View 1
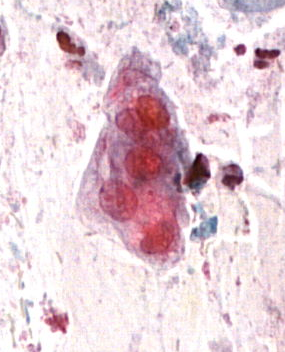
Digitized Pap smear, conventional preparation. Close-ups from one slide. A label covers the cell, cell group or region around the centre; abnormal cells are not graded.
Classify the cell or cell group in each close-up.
Interpretation: abnormal cells (epithelial cell abnormality).
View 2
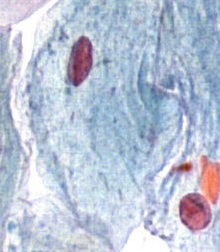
Seen here: negative for intraepithelial lesion or malignancy (NILM).
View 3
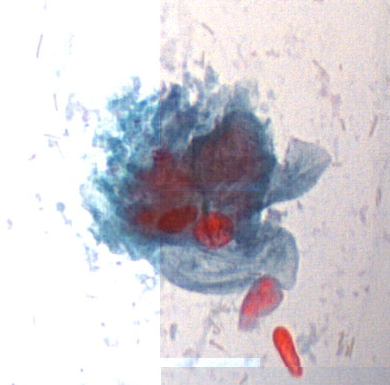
Negative for intraepithelial lesion or malignancy (NILM).
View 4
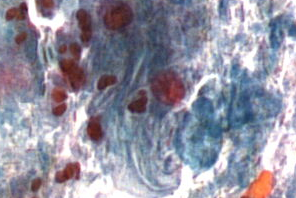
Interpretation: negative for intraepithelial lesion or malignancy (NILM).
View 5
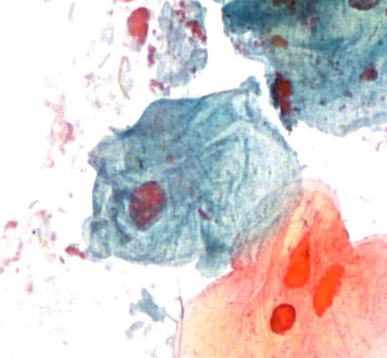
Read as negative for intraepithelial lesion or malignancy (NILM).
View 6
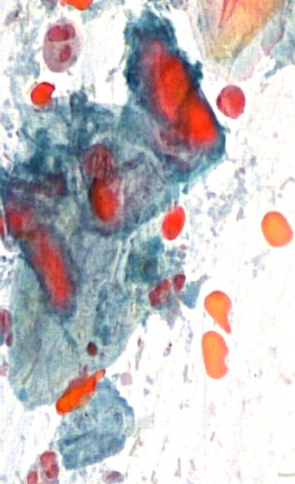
Classified as not interpretable.